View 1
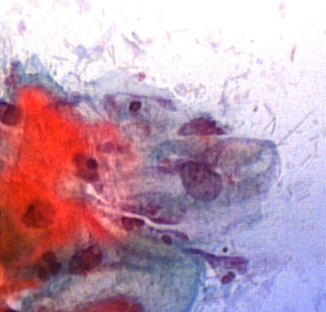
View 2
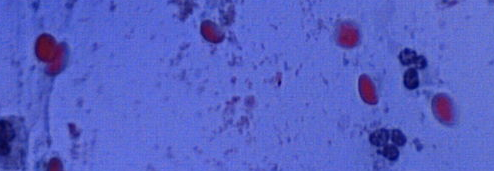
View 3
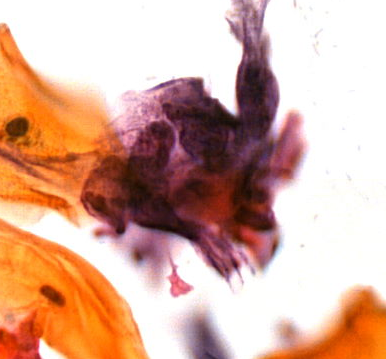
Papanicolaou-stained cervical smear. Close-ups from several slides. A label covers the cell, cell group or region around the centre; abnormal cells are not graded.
View 1: no epithelial abnormality (NILM)
View 2: not suitable for evaluation
View 3: no epithelial abnormality (NILM)